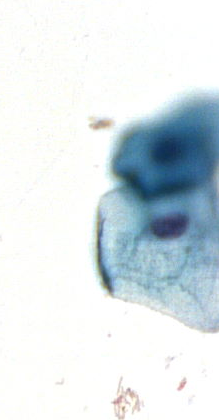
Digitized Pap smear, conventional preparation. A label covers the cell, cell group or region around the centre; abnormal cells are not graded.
{"screening_result": "not interpretable"}